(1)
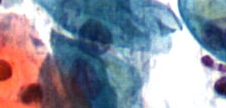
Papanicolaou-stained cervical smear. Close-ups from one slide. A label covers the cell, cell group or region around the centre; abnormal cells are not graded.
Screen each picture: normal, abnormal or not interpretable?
Abnormal epithelial cells.
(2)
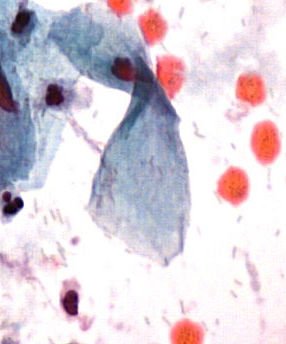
Seen here: normal cells (NILM).
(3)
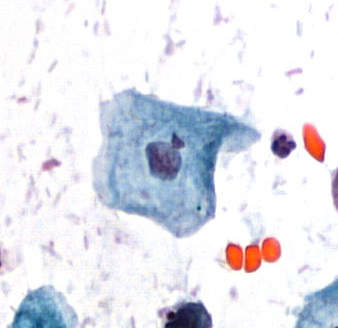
Seen here: abnormal epithelial cells.
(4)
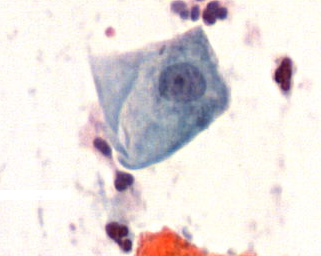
Classified as normal cells (NILM).